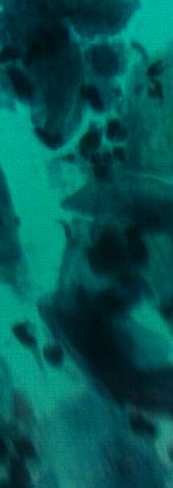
Papanicolaou-stained cervical smear.
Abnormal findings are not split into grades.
Interpretation: not suitable for evaluation.